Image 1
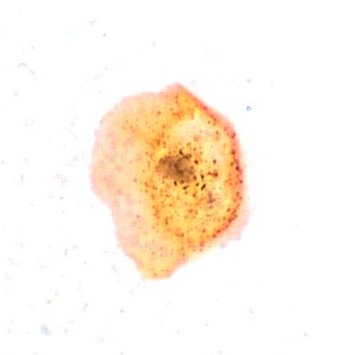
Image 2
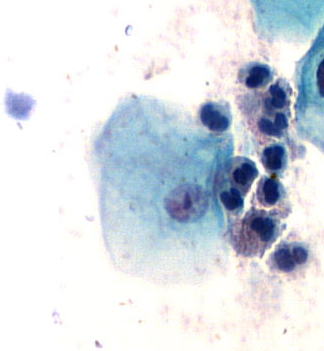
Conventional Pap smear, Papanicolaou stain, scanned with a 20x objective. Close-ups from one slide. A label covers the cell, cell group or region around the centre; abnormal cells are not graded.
{"image_1": "normal cells (NILM)", "image_2": "normal cells (NILM)"}